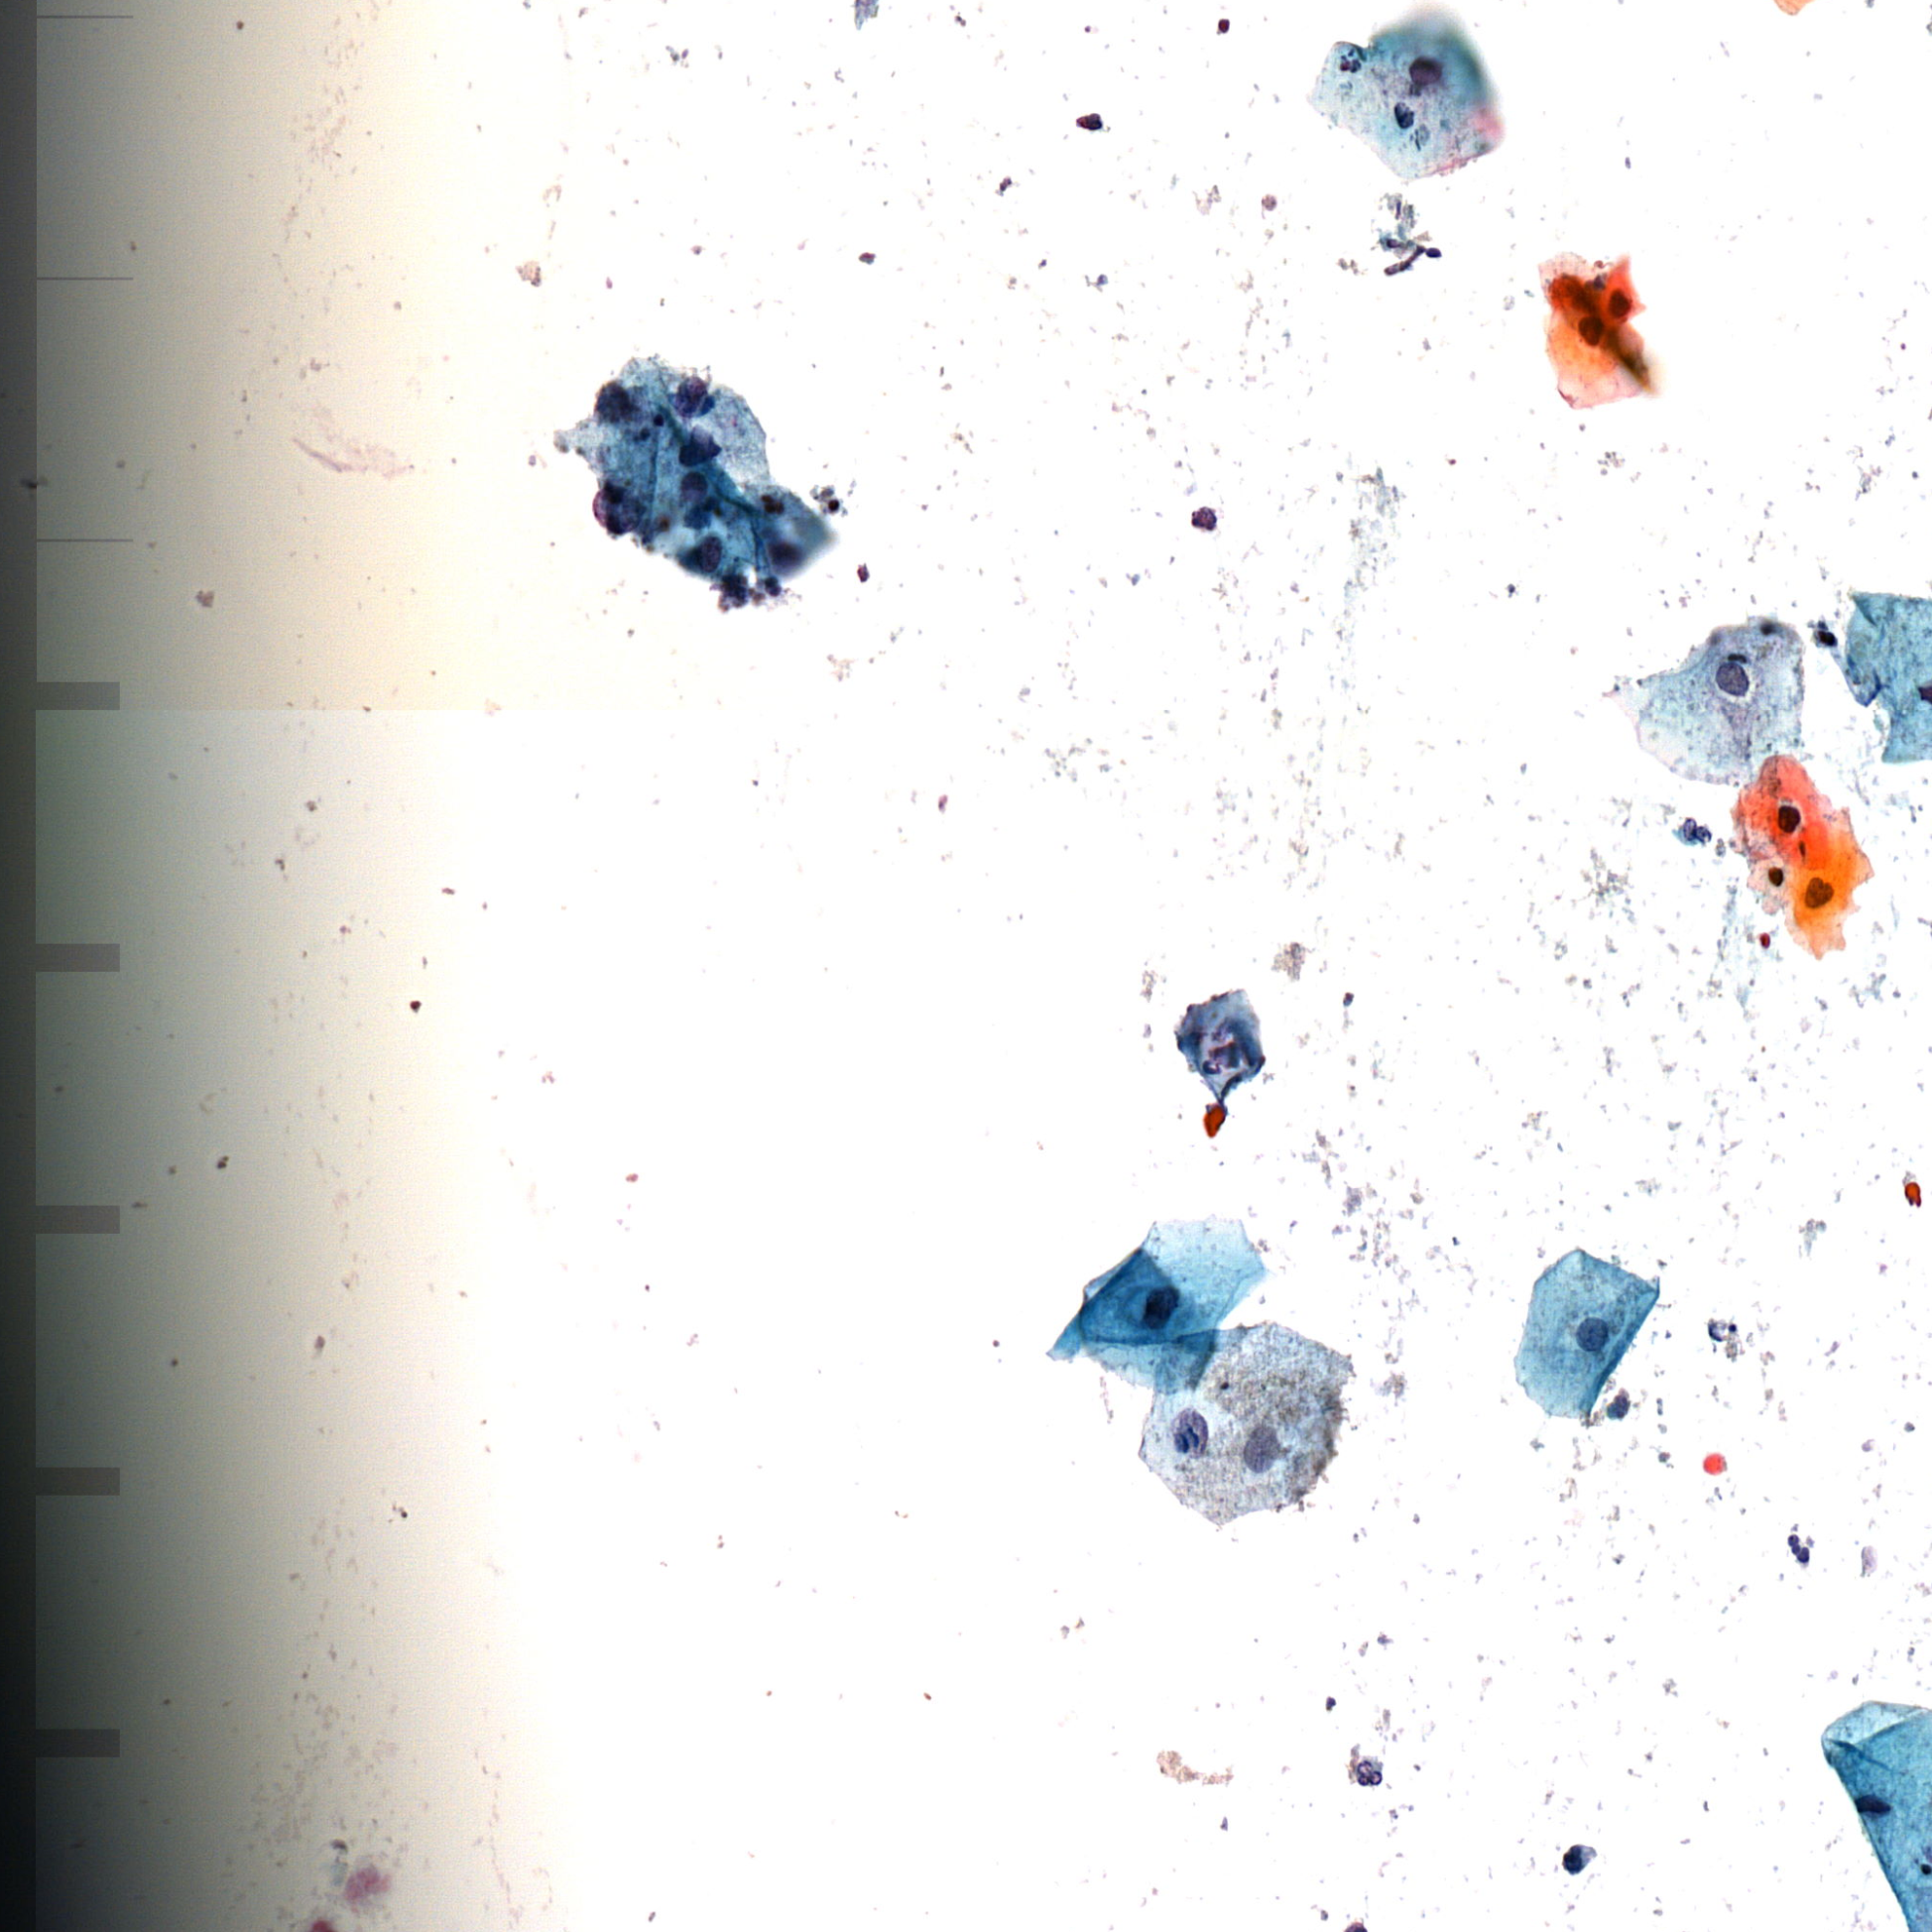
Papanicolaou-stained cervical smear.
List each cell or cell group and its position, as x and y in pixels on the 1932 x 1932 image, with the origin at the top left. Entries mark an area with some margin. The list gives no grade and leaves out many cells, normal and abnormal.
Negative for intraepithelial lesion or malignancy (NILM): x=1416, y=100; x=1596, y=330; x=1716, y=678; x=1889, y=680; x=1797, y=832; x=1158, y=1305; x=1579, y=1332; x=1293, y=1397; x=1883, y=1779